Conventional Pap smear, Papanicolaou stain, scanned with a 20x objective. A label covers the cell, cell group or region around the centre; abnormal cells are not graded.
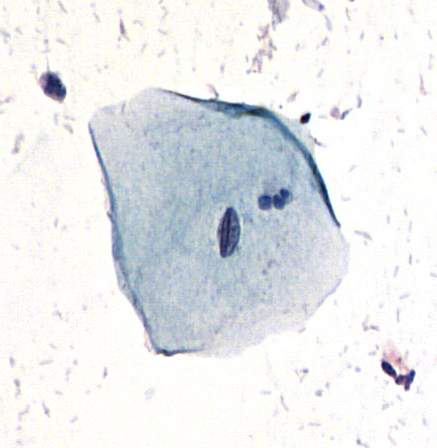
Normal, NILM.